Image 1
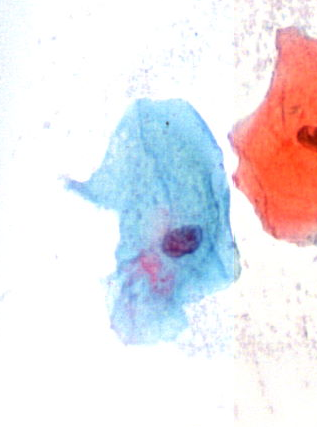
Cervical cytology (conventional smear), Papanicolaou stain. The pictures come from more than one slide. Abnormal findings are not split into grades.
Read as normal, NILM.
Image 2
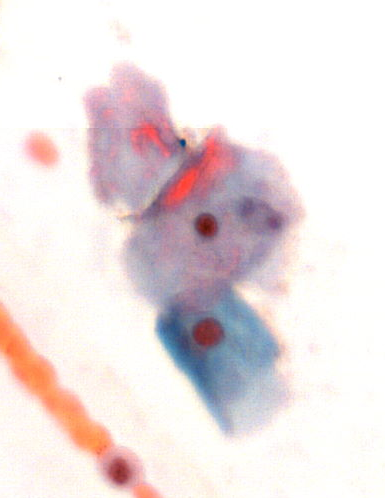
Seen here: normal, NILM.
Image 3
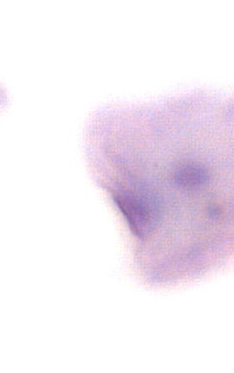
Classified as not suitable for evaluation.
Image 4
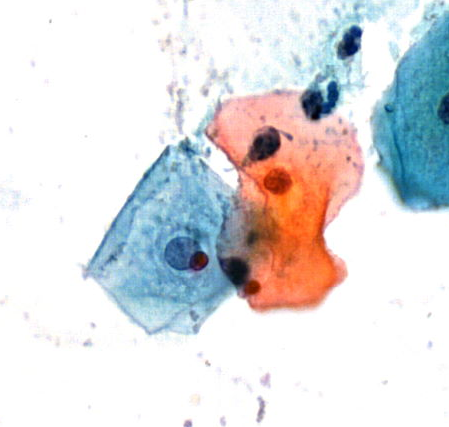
Seen here: normal, NILM.
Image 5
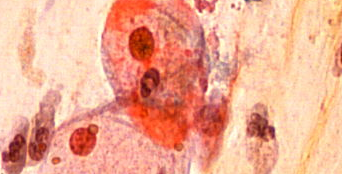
Seen here: normal, NILM.
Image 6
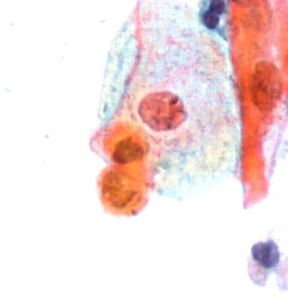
Seen here: epithelial cell abnormality.